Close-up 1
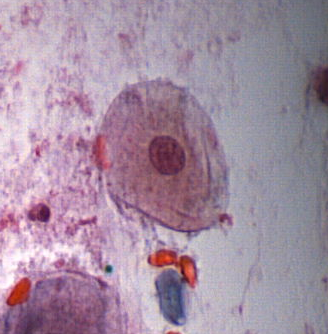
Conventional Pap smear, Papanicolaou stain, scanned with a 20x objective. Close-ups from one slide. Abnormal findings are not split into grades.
Interpretation: normal, NILM.
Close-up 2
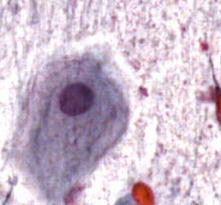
Classified as normal, NILM.
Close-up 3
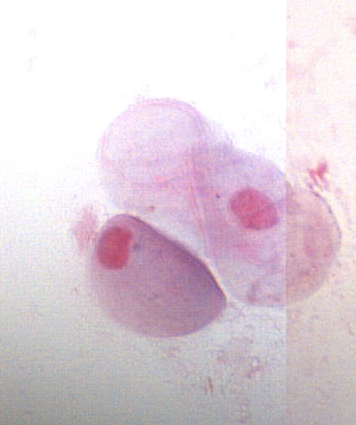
Classified as epithelial cell abnormality.
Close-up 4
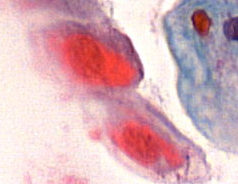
Interpretation: epithelial cell abnormality.
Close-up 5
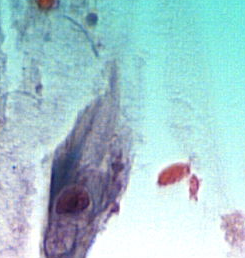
Interpretation: epithelial cell abnormality.